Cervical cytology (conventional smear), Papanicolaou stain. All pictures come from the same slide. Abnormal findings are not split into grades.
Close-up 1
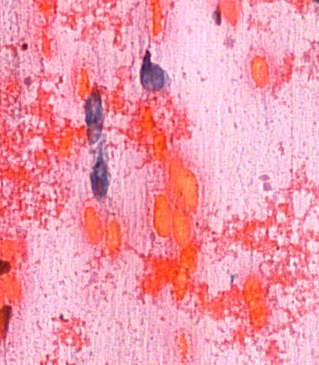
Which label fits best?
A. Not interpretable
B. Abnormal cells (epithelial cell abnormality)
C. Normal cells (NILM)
A. Not interpretable
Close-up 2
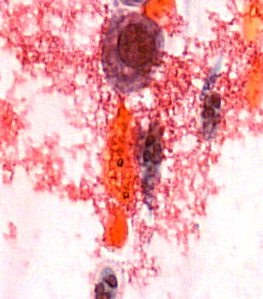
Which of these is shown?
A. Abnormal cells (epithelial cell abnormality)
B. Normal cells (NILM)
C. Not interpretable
B. Normal cells (NILM)